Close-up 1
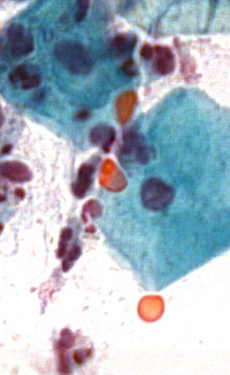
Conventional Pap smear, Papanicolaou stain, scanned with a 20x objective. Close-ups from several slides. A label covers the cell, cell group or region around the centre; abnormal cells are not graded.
Classified as normal cells (NILM).
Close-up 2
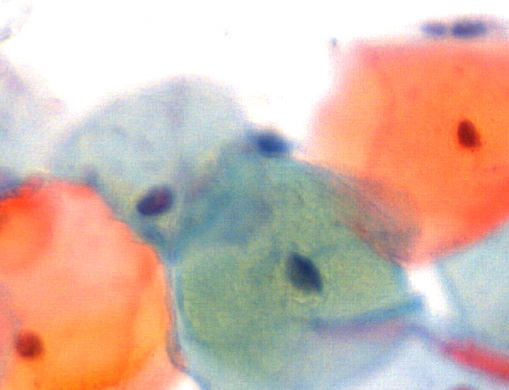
Normal cells (NILM).
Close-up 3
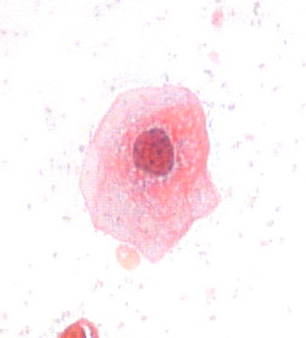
Classified as abnormal cells (epithelial cell abnormality).
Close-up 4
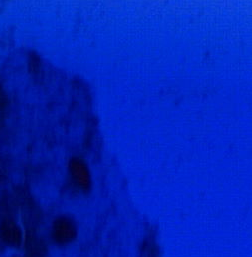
Unsuitable for assessment.